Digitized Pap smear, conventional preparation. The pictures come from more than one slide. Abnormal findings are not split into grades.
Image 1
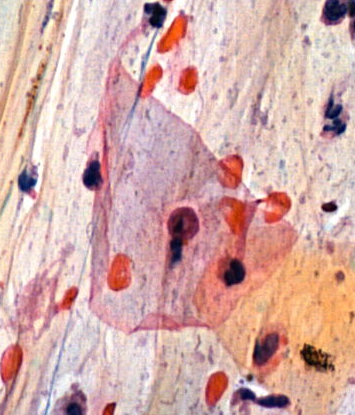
Read as normal, NILM.
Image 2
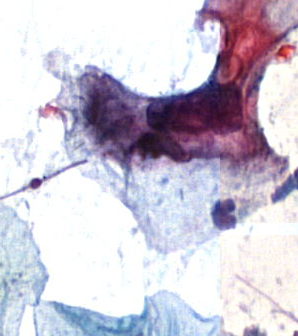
Classified as abnormal cells (epithelial cell abnormality).
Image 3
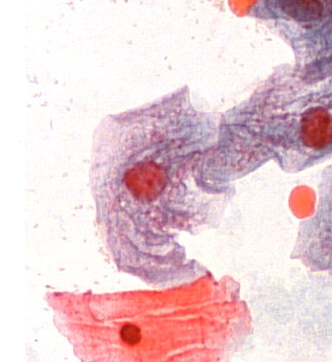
Interpretation: abnormal cells (epithelial cell abnormality).
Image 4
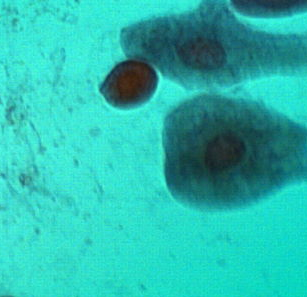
Classified as normal, NILM.